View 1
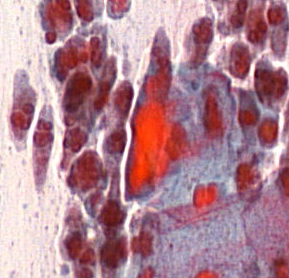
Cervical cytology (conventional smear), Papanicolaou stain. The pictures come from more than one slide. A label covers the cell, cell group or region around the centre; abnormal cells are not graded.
Screening result: unsuitable for assessment
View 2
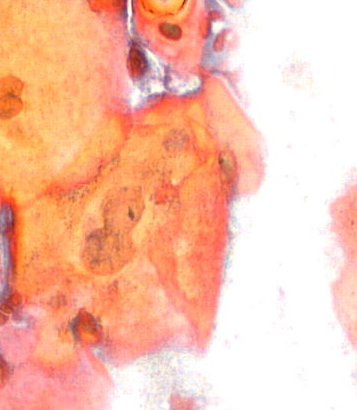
Screening result: unsuitable for assessment
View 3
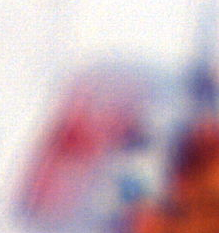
Screening result: unsuitable for assessment